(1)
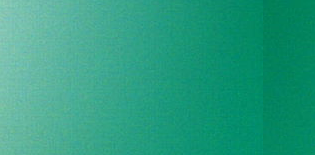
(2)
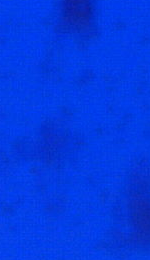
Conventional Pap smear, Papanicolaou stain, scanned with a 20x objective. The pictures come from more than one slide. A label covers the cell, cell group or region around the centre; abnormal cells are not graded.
Image 1: not suitable for evaluation
Image 2: not suitable for evaluation